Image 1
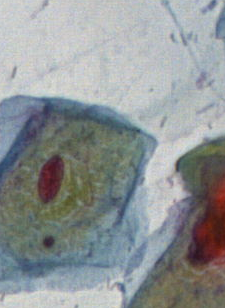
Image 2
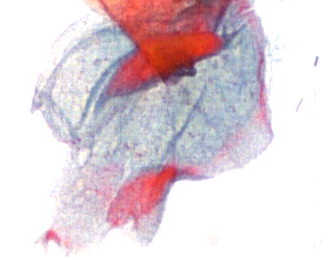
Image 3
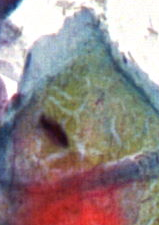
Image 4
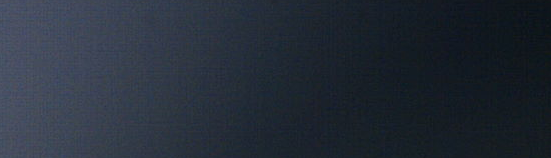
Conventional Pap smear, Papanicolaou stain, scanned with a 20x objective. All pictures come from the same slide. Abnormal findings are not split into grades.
Image 1: not interpretable
Image 2: abnormal epithelial cells
Image 3: not interpretable
Image 4: not interpretable